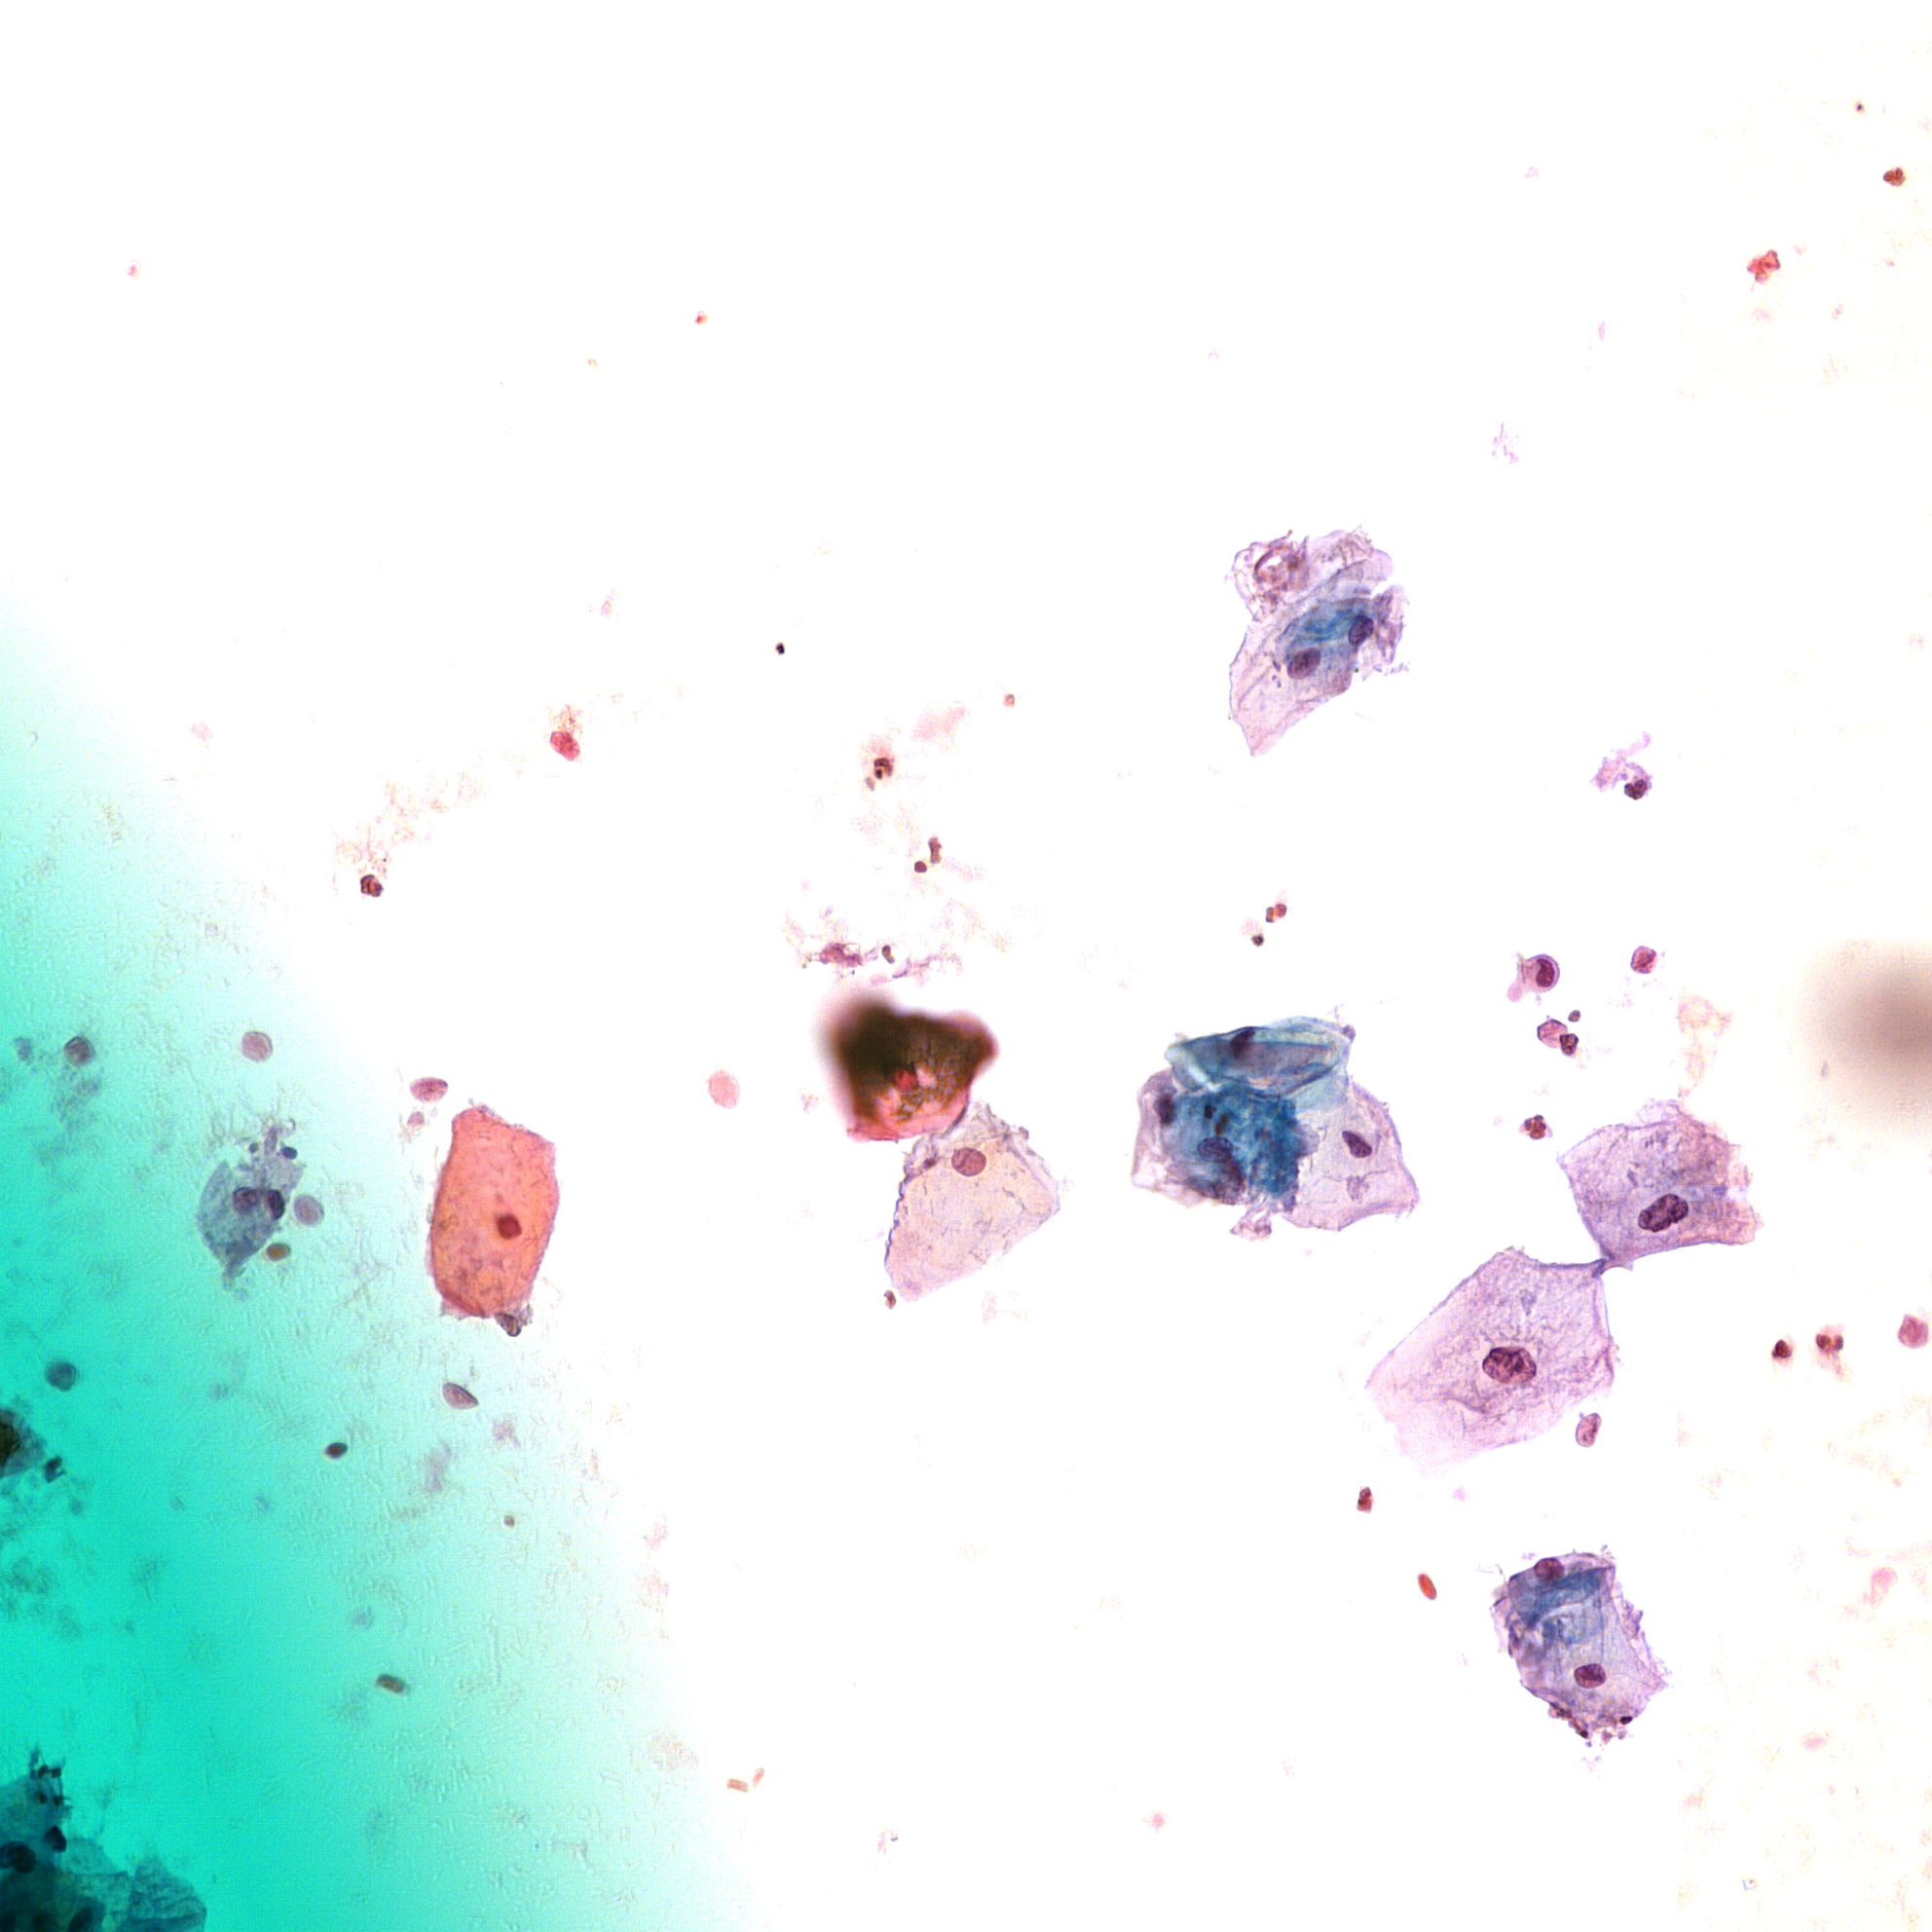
Papanicolaou-stained cervical smear.
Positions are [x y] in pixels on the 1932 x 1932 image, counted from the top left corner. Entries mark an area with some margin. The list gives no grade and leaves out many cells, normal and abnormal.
Abnormal cells (epithelial cell abnormality): [1659 1184]; [1509 1351]
Negative for intraepithelial lesion or malignancy (NILM): [1275 1117]; [275 1203]; [495 1220]; [1580 1643]